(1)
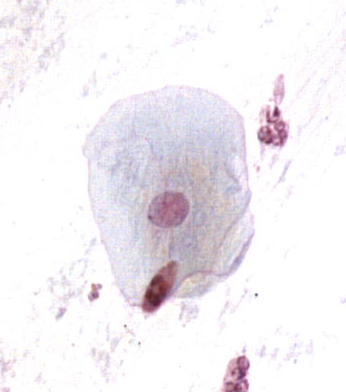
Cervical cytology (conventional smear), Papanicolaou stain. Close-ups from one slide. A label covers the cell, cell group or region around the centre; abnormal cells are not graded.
Read as negative for intraepithelial lesion or malignancy (NILM).
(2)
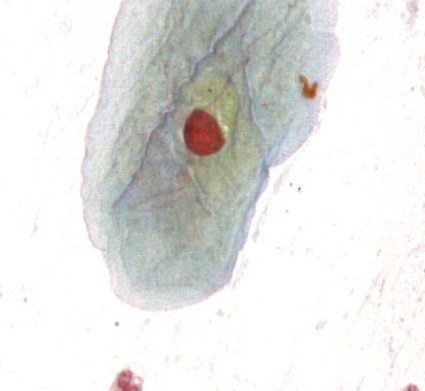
Interpretation: negative for intraepithelial lesion or malignancy (NILM).